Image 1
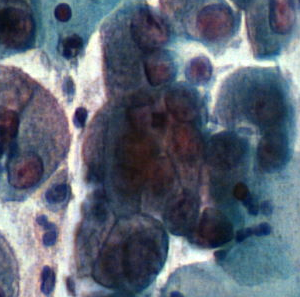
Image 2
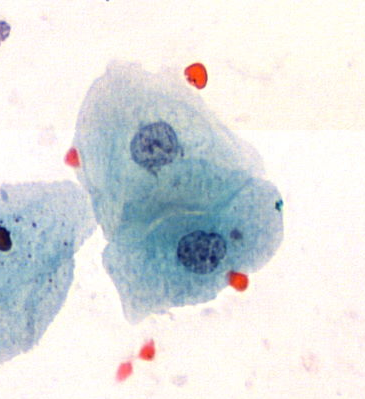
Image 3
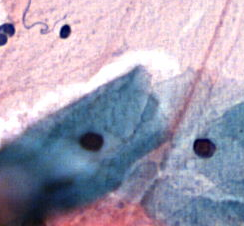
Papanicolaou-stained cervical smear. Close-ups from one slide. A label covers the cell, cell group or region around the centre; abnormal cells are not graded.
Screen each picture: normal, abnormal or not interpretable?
Image 1: abnormal epithelial cells
Image 2: abnormal epithelial cells
Image 3: negative for intraepithelial lesion or malignancy (NILM)